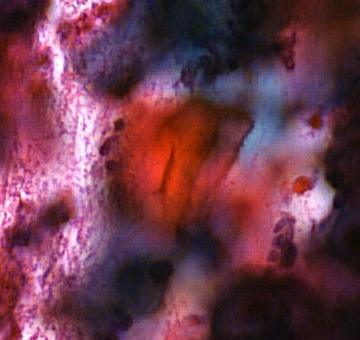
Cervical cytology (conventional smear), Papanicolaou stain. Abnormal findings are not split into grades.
Classified as not suitable for evaluation.